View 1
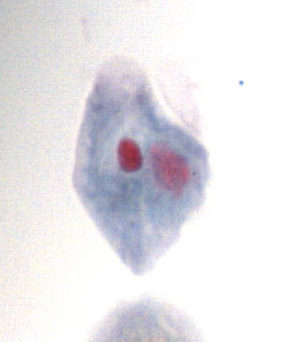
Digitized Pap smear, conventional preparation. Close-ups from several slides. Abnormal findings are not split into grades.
Normal cells (NILM).
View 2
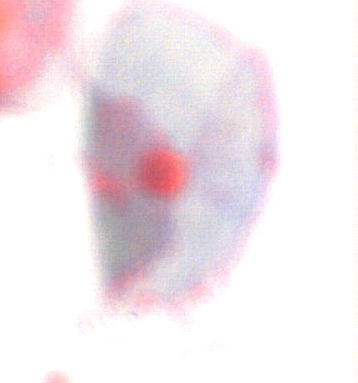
Interpretation: not interpretable.
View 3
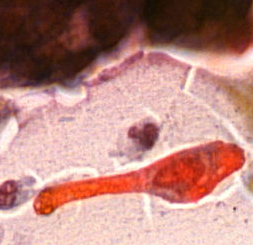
Read as abnormal cells (epithelial cell abnormality).